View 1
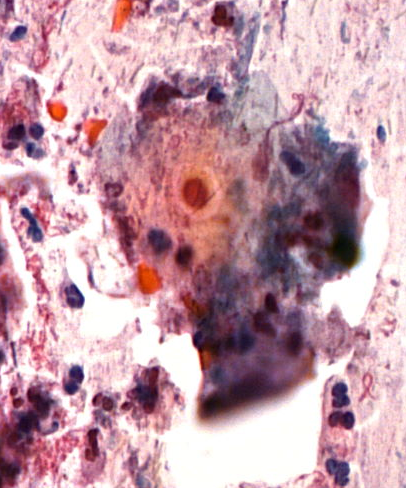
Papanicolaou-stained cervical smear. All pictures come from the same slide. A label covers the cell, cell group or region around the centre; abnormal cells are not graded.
{"screening_result": "not interpretable"}
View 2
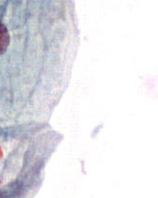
{"screening_result": "not interpretable"}
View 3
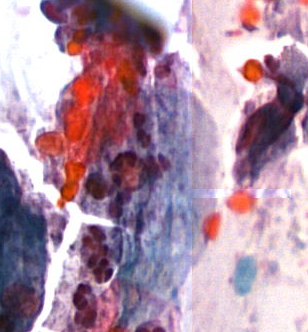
{"screening_result": "not interpretable"}